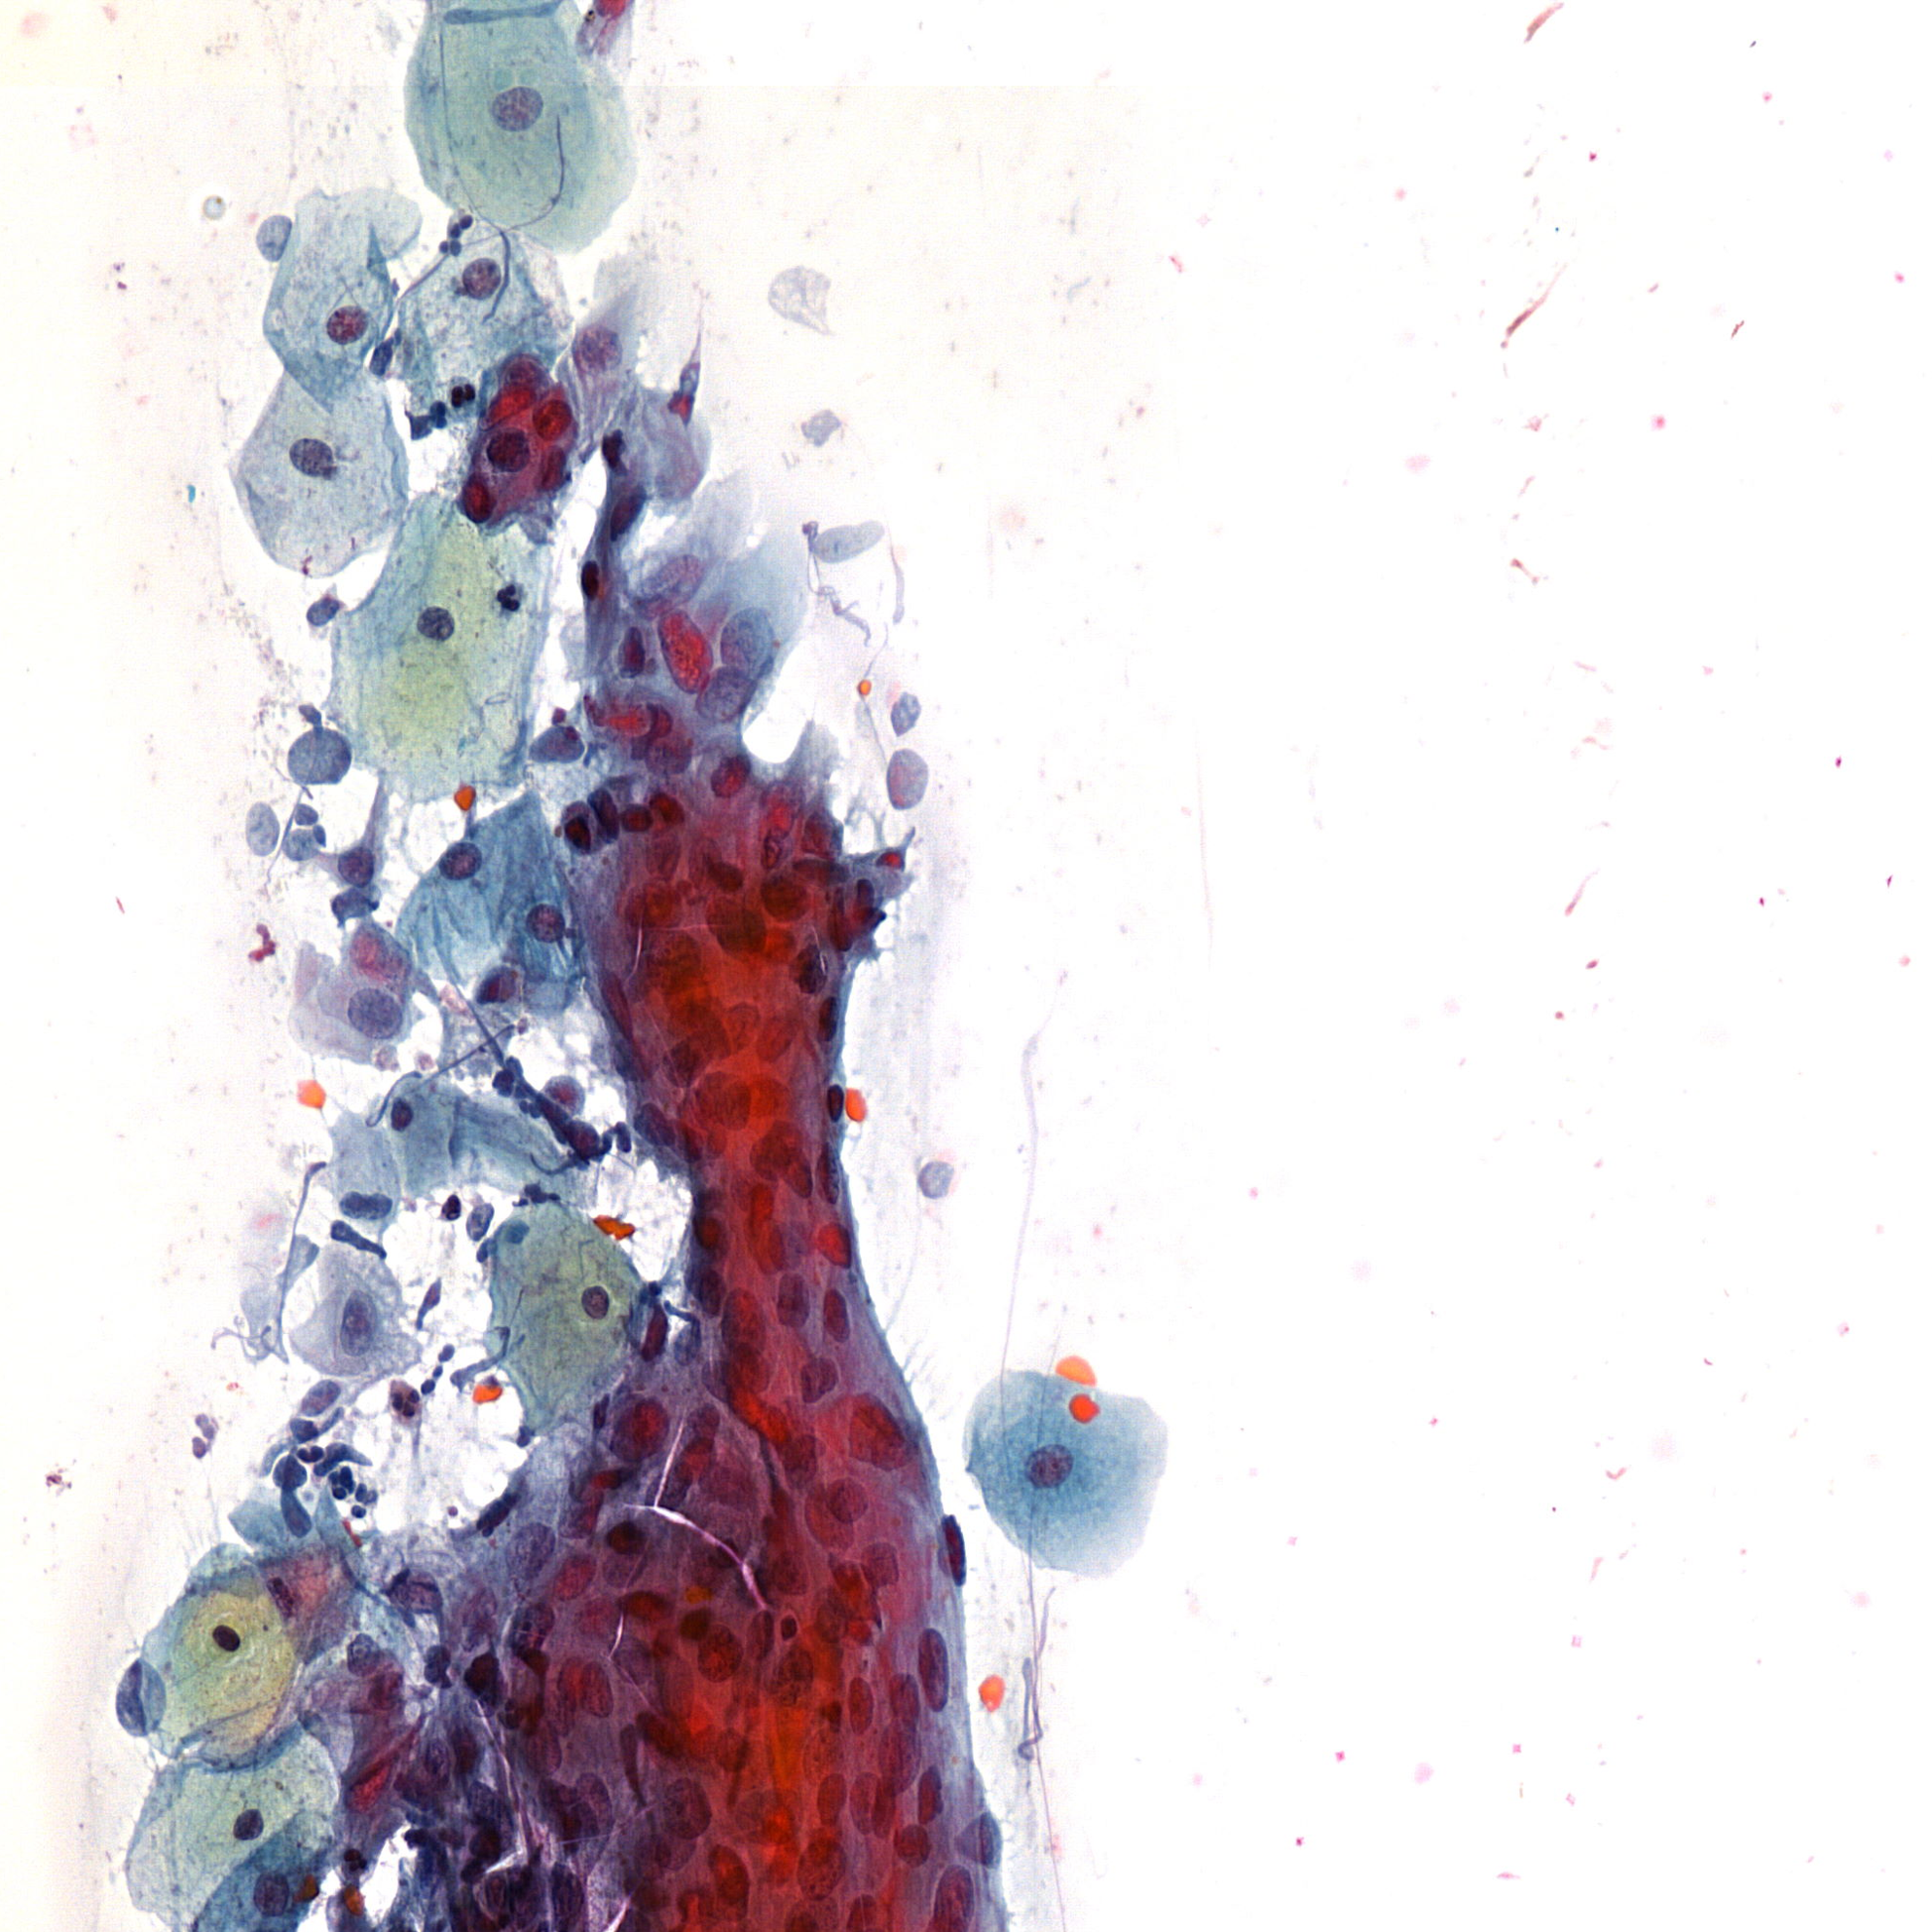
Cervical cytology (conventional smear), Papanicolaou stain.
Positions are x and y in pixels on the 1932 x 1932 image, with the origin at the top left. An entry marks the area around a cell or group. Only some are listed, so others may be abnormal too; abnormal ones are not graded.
- x=510, y=169: no epithelial abnormality (NILM)
- x=487, y=1877: abnormal cells (epithelial cell abnormality)